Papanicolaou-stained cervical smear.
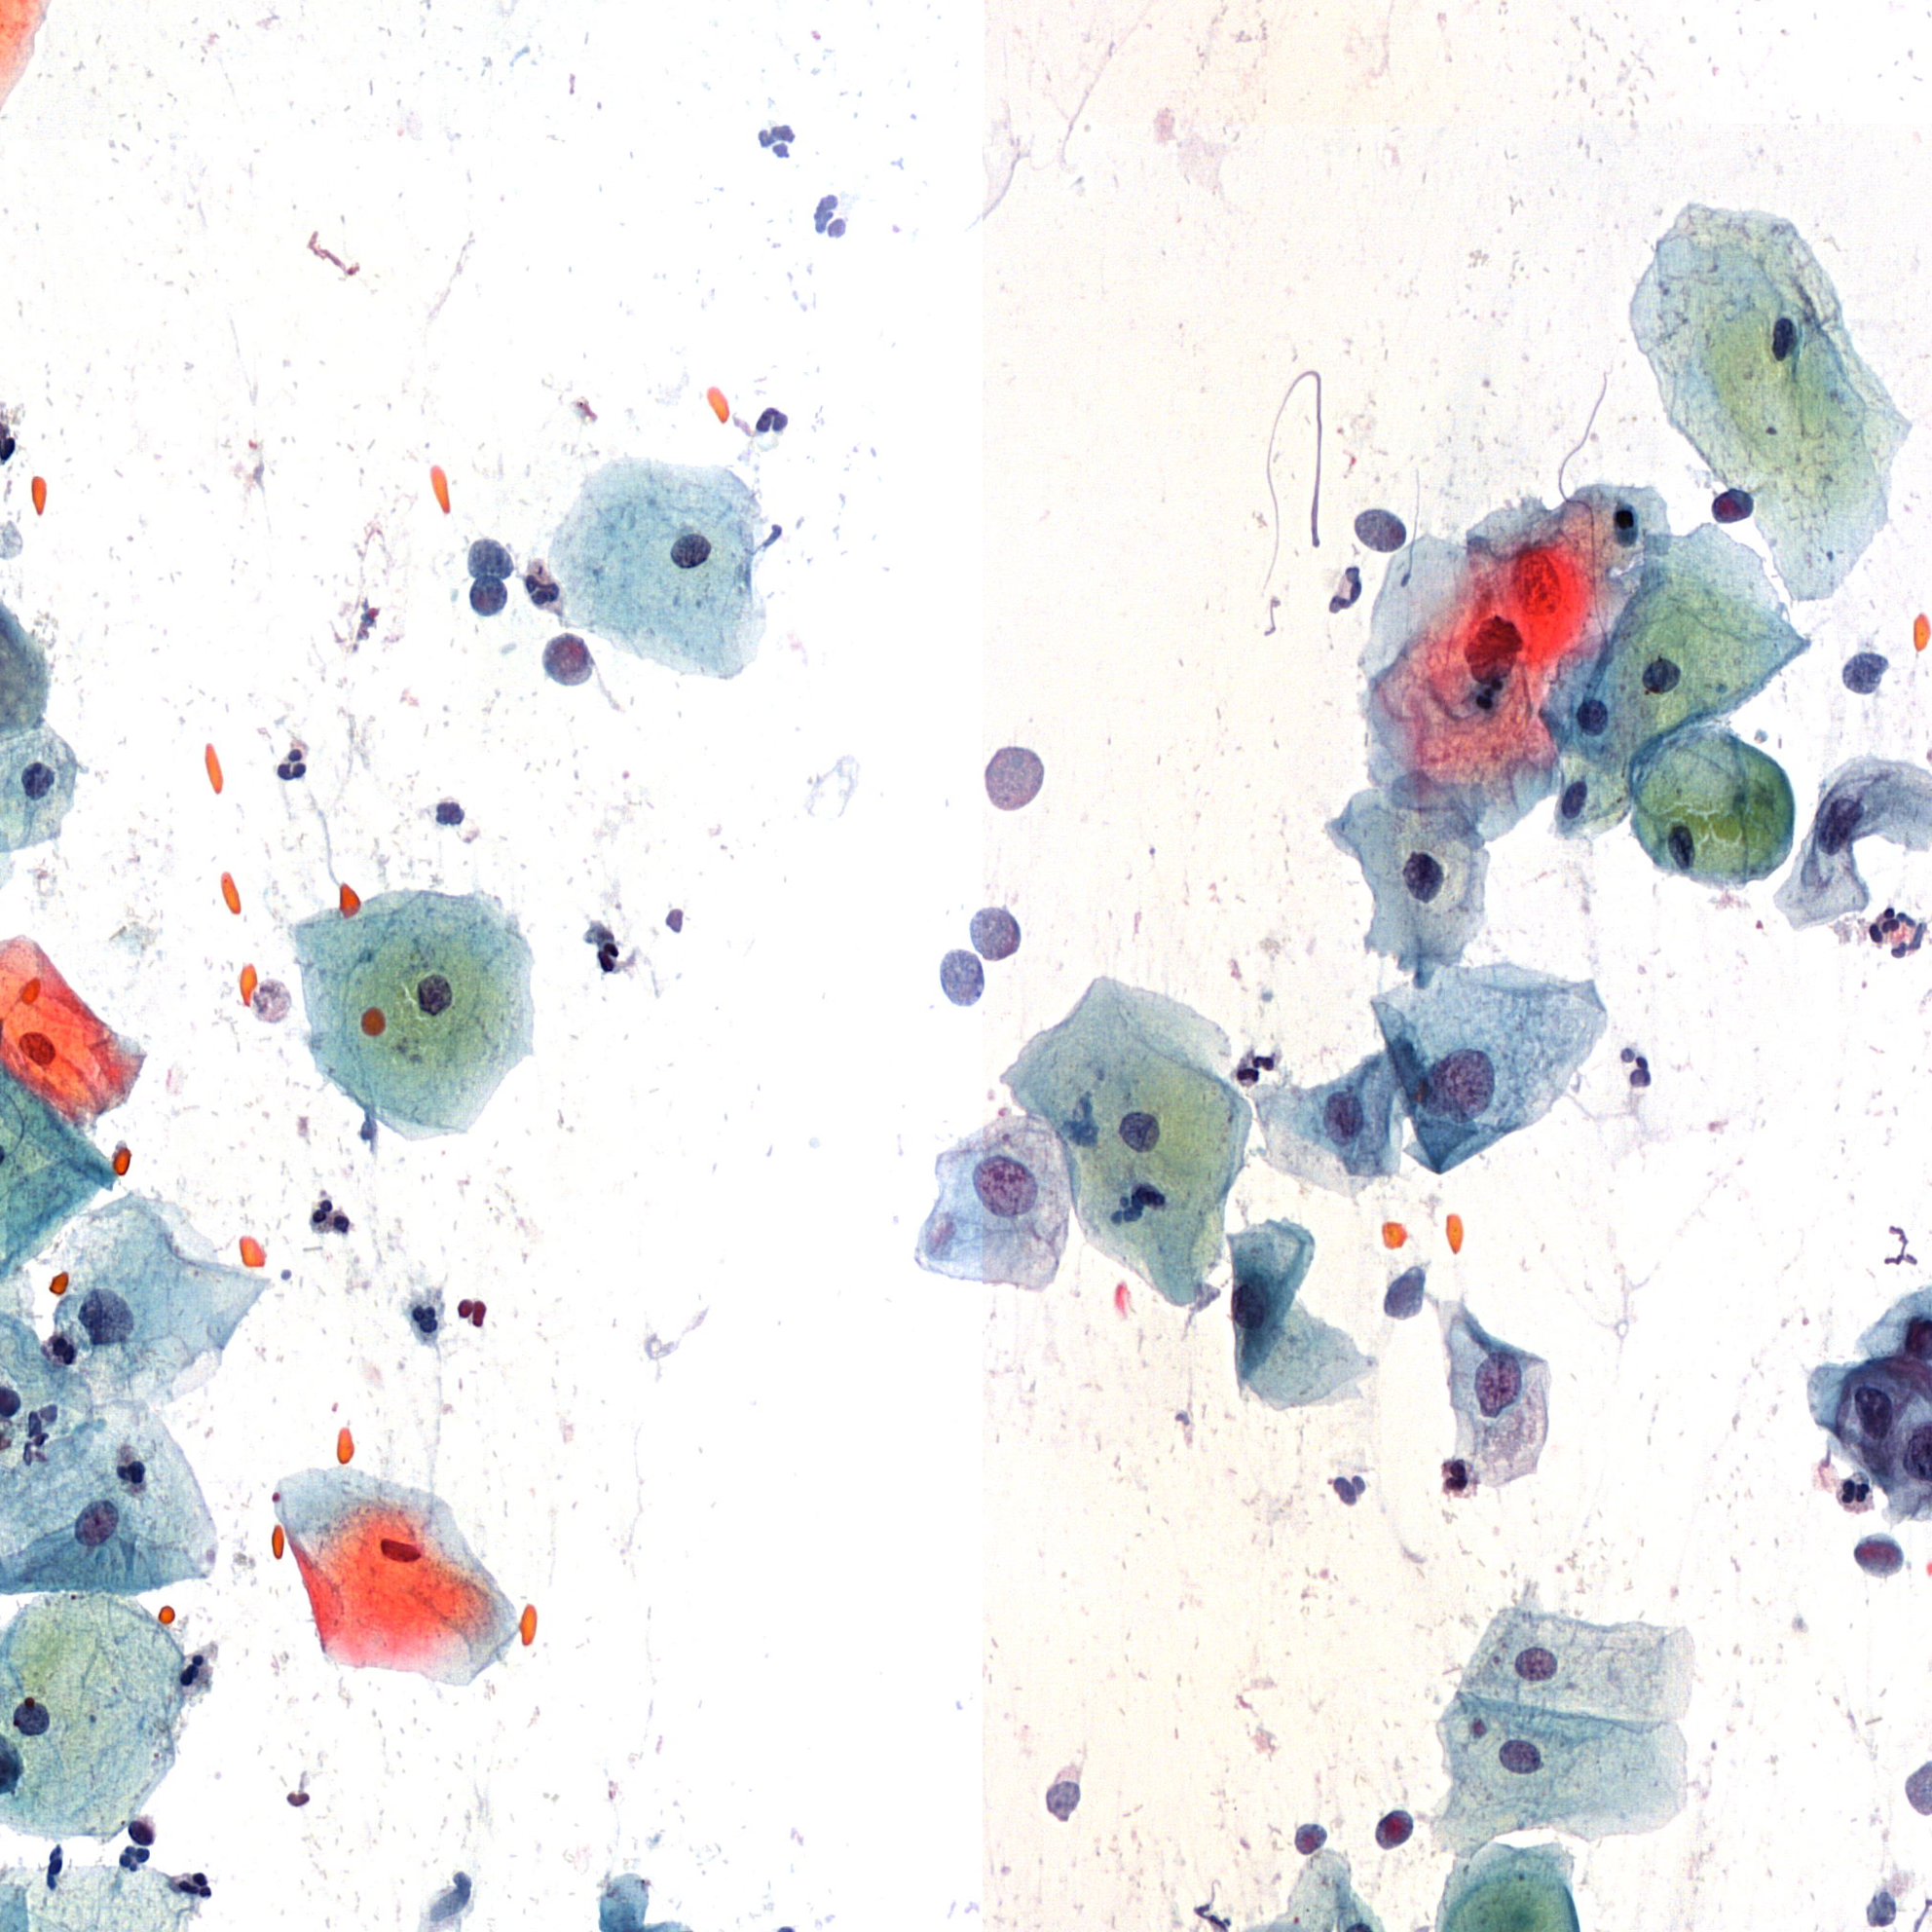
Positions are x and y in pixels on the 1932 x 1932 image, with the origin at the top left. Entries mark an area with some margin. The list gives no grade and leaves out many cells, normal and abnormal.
Abnormal epithelial cells: x=170, y=1303; x=1499, y=1379; x=1876, y=1417
No epithelial abnormality (NILM): x=660, y=562; x=5, y=696; x=414, y=1015; x=1174, y=1282; x=390, y=1582; x=1556, y=1757